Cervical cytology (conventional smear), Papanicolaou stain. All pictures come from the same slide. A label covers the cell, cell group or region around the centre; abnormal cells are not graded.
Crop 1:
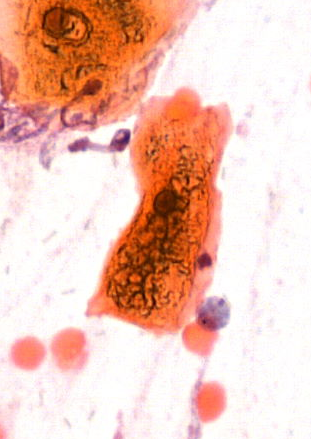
Interpretation: no epithelial abnormality (NILM).
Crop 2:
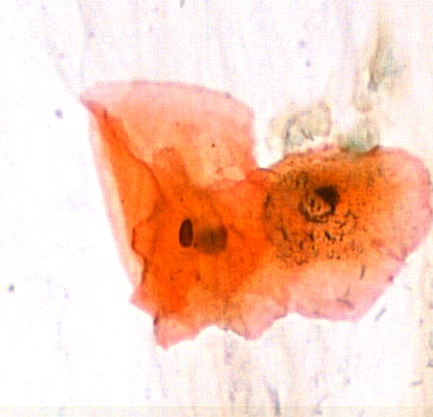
Classified as no epithelial abnormality (NILM).
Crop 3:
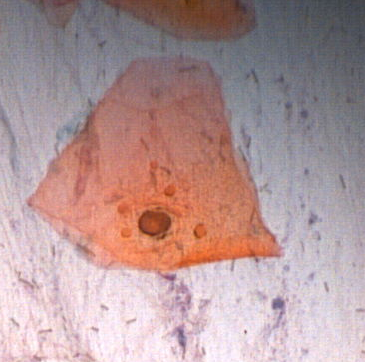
Classified as no epithelial abnormality (NILM).
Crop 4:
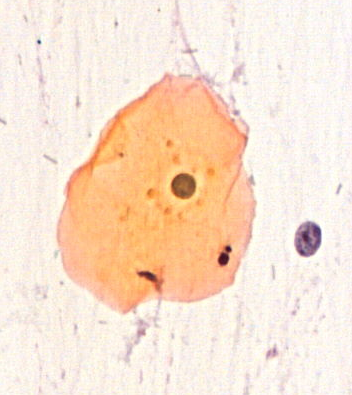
No epithelial abnormality (NILM).
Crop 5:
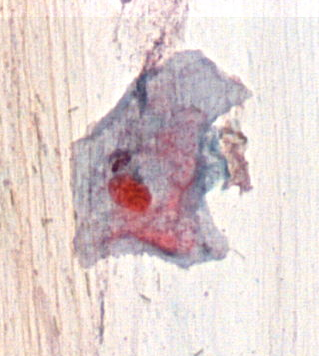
Read as no epithelial abnormality (NILM).